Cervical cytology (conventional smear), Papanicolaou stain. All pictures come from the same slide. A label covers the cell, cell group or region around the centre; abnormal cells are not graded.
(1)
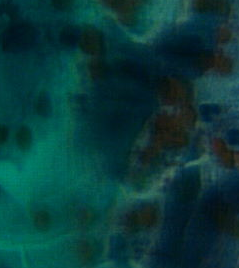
Seen here: unsuitable for assessment.
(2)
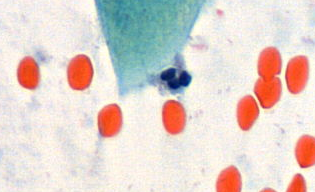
Interpretation: unsuitable for assessment.
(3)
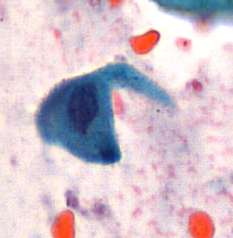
Classified as normal cells (NILM).
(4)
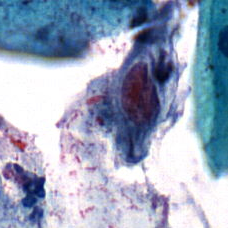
Interpretation: abnormal cells (epithelial cell abnormality).
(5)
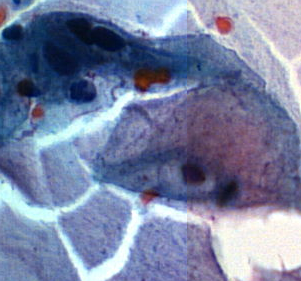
Read as abnormal cells (epithelial cell abnormality).